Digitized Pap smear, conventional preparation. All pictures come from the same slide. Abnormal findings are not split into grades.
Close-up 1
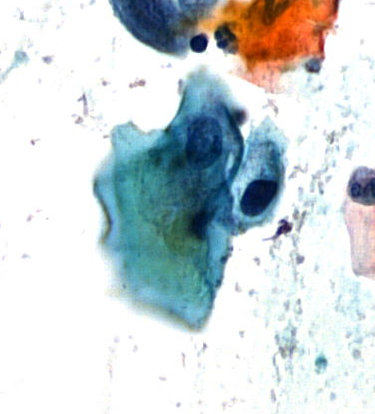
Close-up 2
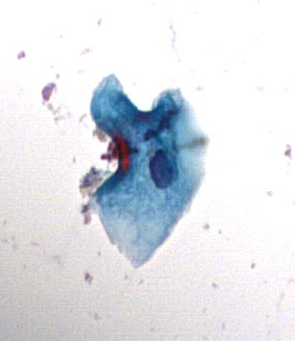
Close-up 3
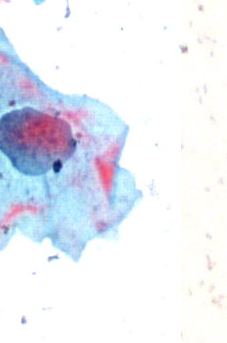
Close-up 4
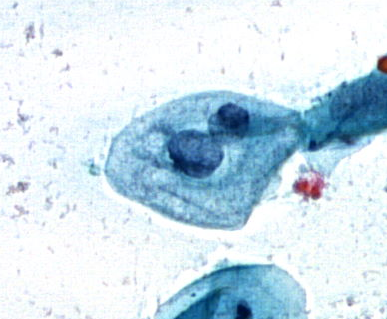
Close-up 1: abnormal cells (epithelial cell abnormality)
Close-up 2: negative for intraepithelial lesion or malignancy (NILM)
Close-up 3: abnormal cells (epithelial cell abnormality)
Close-up 4: abnormal cells (epithelial cell abnormality)